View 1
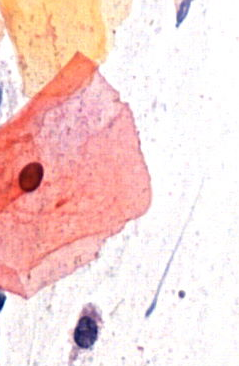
Cervical cytology (conventional smear), Papanicolaou stain.
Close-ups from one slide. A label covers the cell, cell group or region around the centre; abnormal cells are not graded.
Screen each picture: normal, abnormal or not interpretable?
Read as normal, NILM.
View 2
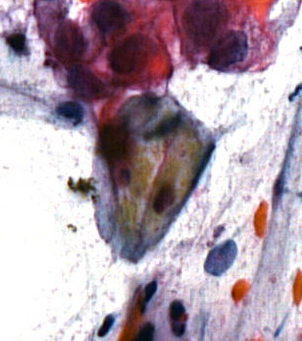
Read as abnormal cells (epithelial cell abnormality).
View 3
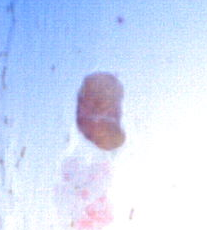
Classified as not interpretable.